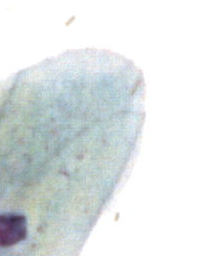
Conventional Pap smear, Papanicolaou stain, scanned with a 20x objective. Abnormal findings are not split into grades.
Read as not interpretable.